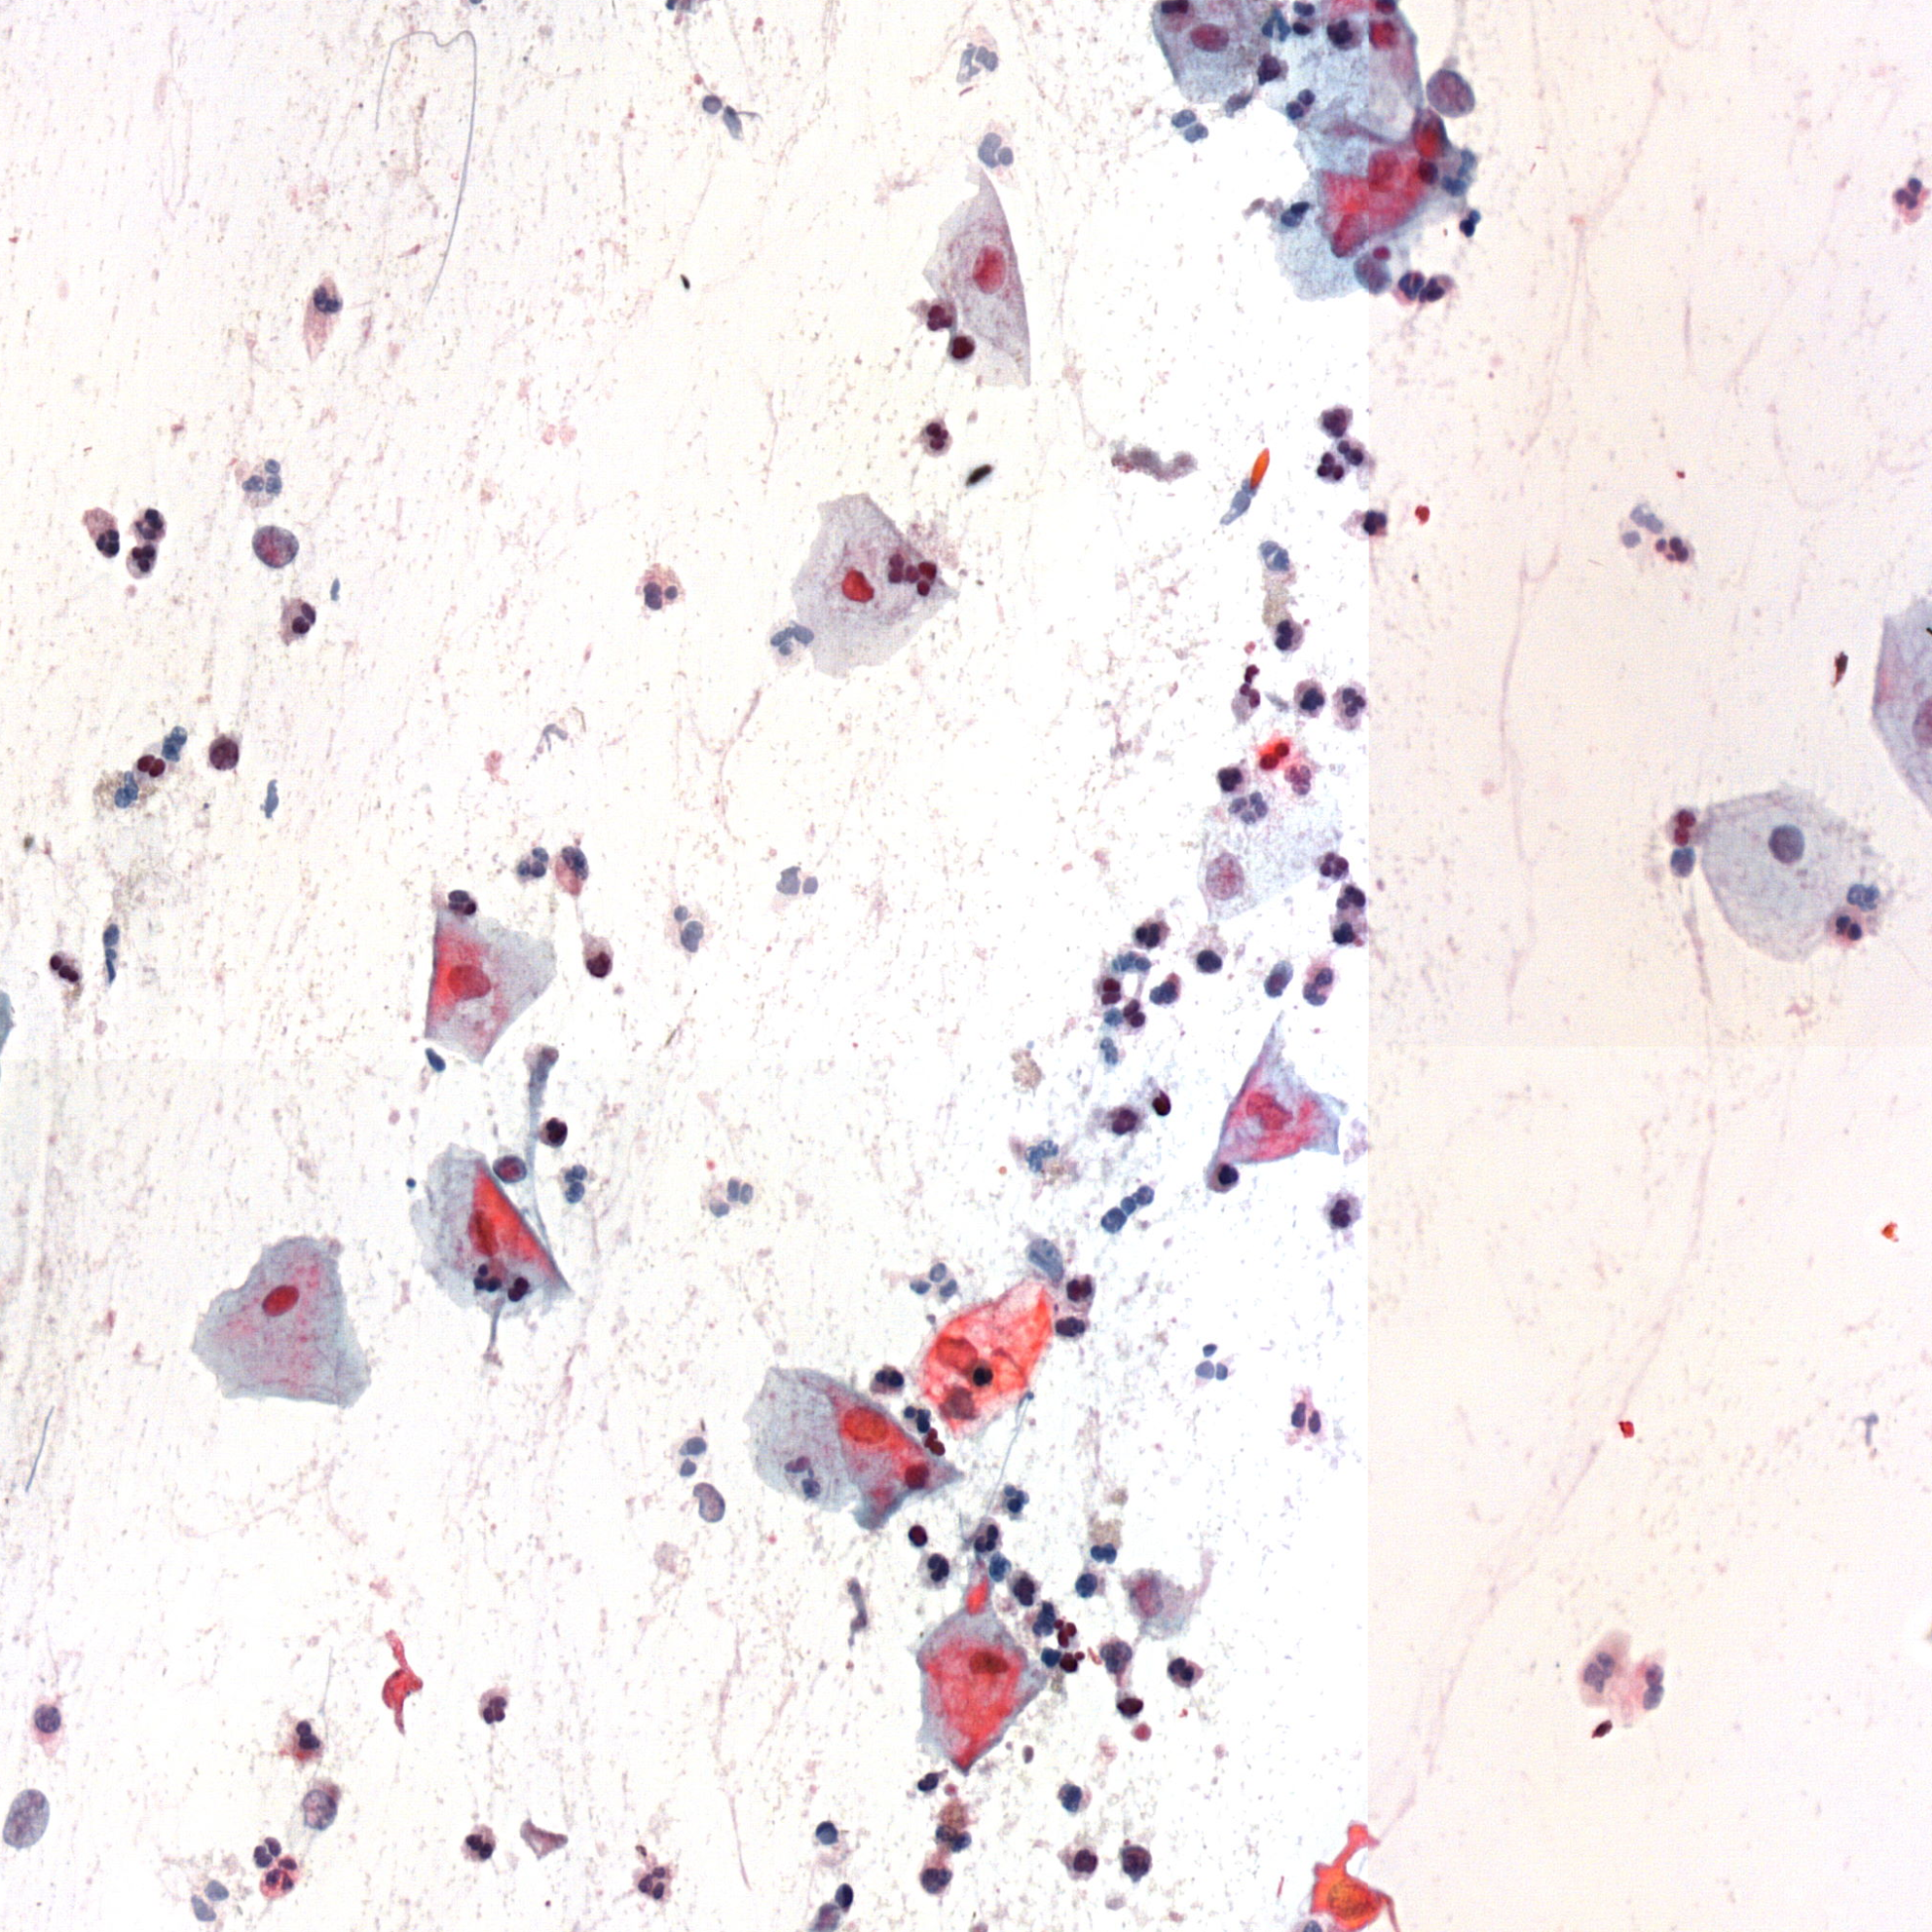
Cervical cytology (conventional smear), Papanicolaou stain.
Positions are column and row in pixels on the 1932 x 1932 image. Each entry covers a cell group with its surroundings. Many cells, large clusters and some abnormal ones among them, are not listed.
Abnormal epithelial cells: column 995, row 1342
Negative for intraepithelial lesion or malignancy (NILM): column 1235, row 51; column 1287, row 1123; column 289, row 1317; column 974, row 1686
Not suitable for evaluation: column 1906, row 708